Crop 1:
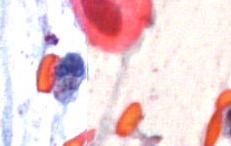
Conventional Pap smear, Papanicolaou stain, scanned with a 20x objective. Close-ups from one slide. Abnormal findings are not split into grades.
Classified as abnormal cells (epithelial cell abnormality).
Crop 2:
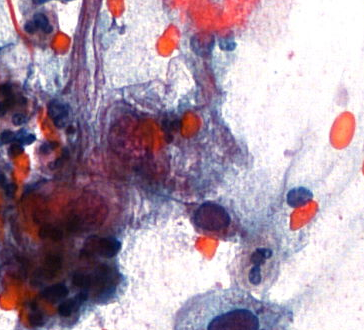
Interpretation: abnormal cells (epithelial cell abnormality).
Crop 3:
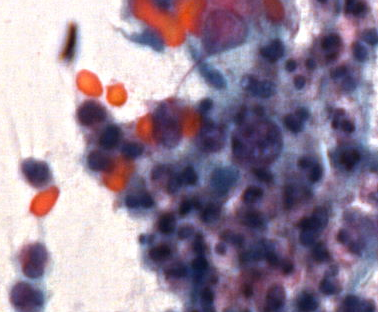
Abnormal cells (epithelial cell abnormality).
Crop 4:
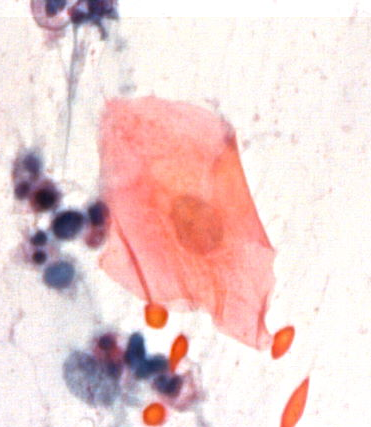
Interpretation: abnormal cells (epithelial cell abnormality).
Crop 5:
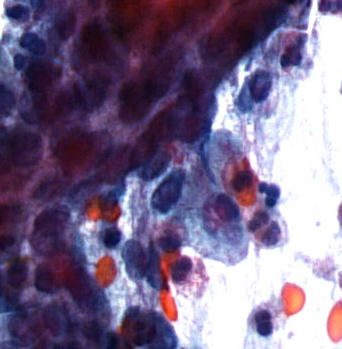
Abnormal cells (epithelial cell abnormality).